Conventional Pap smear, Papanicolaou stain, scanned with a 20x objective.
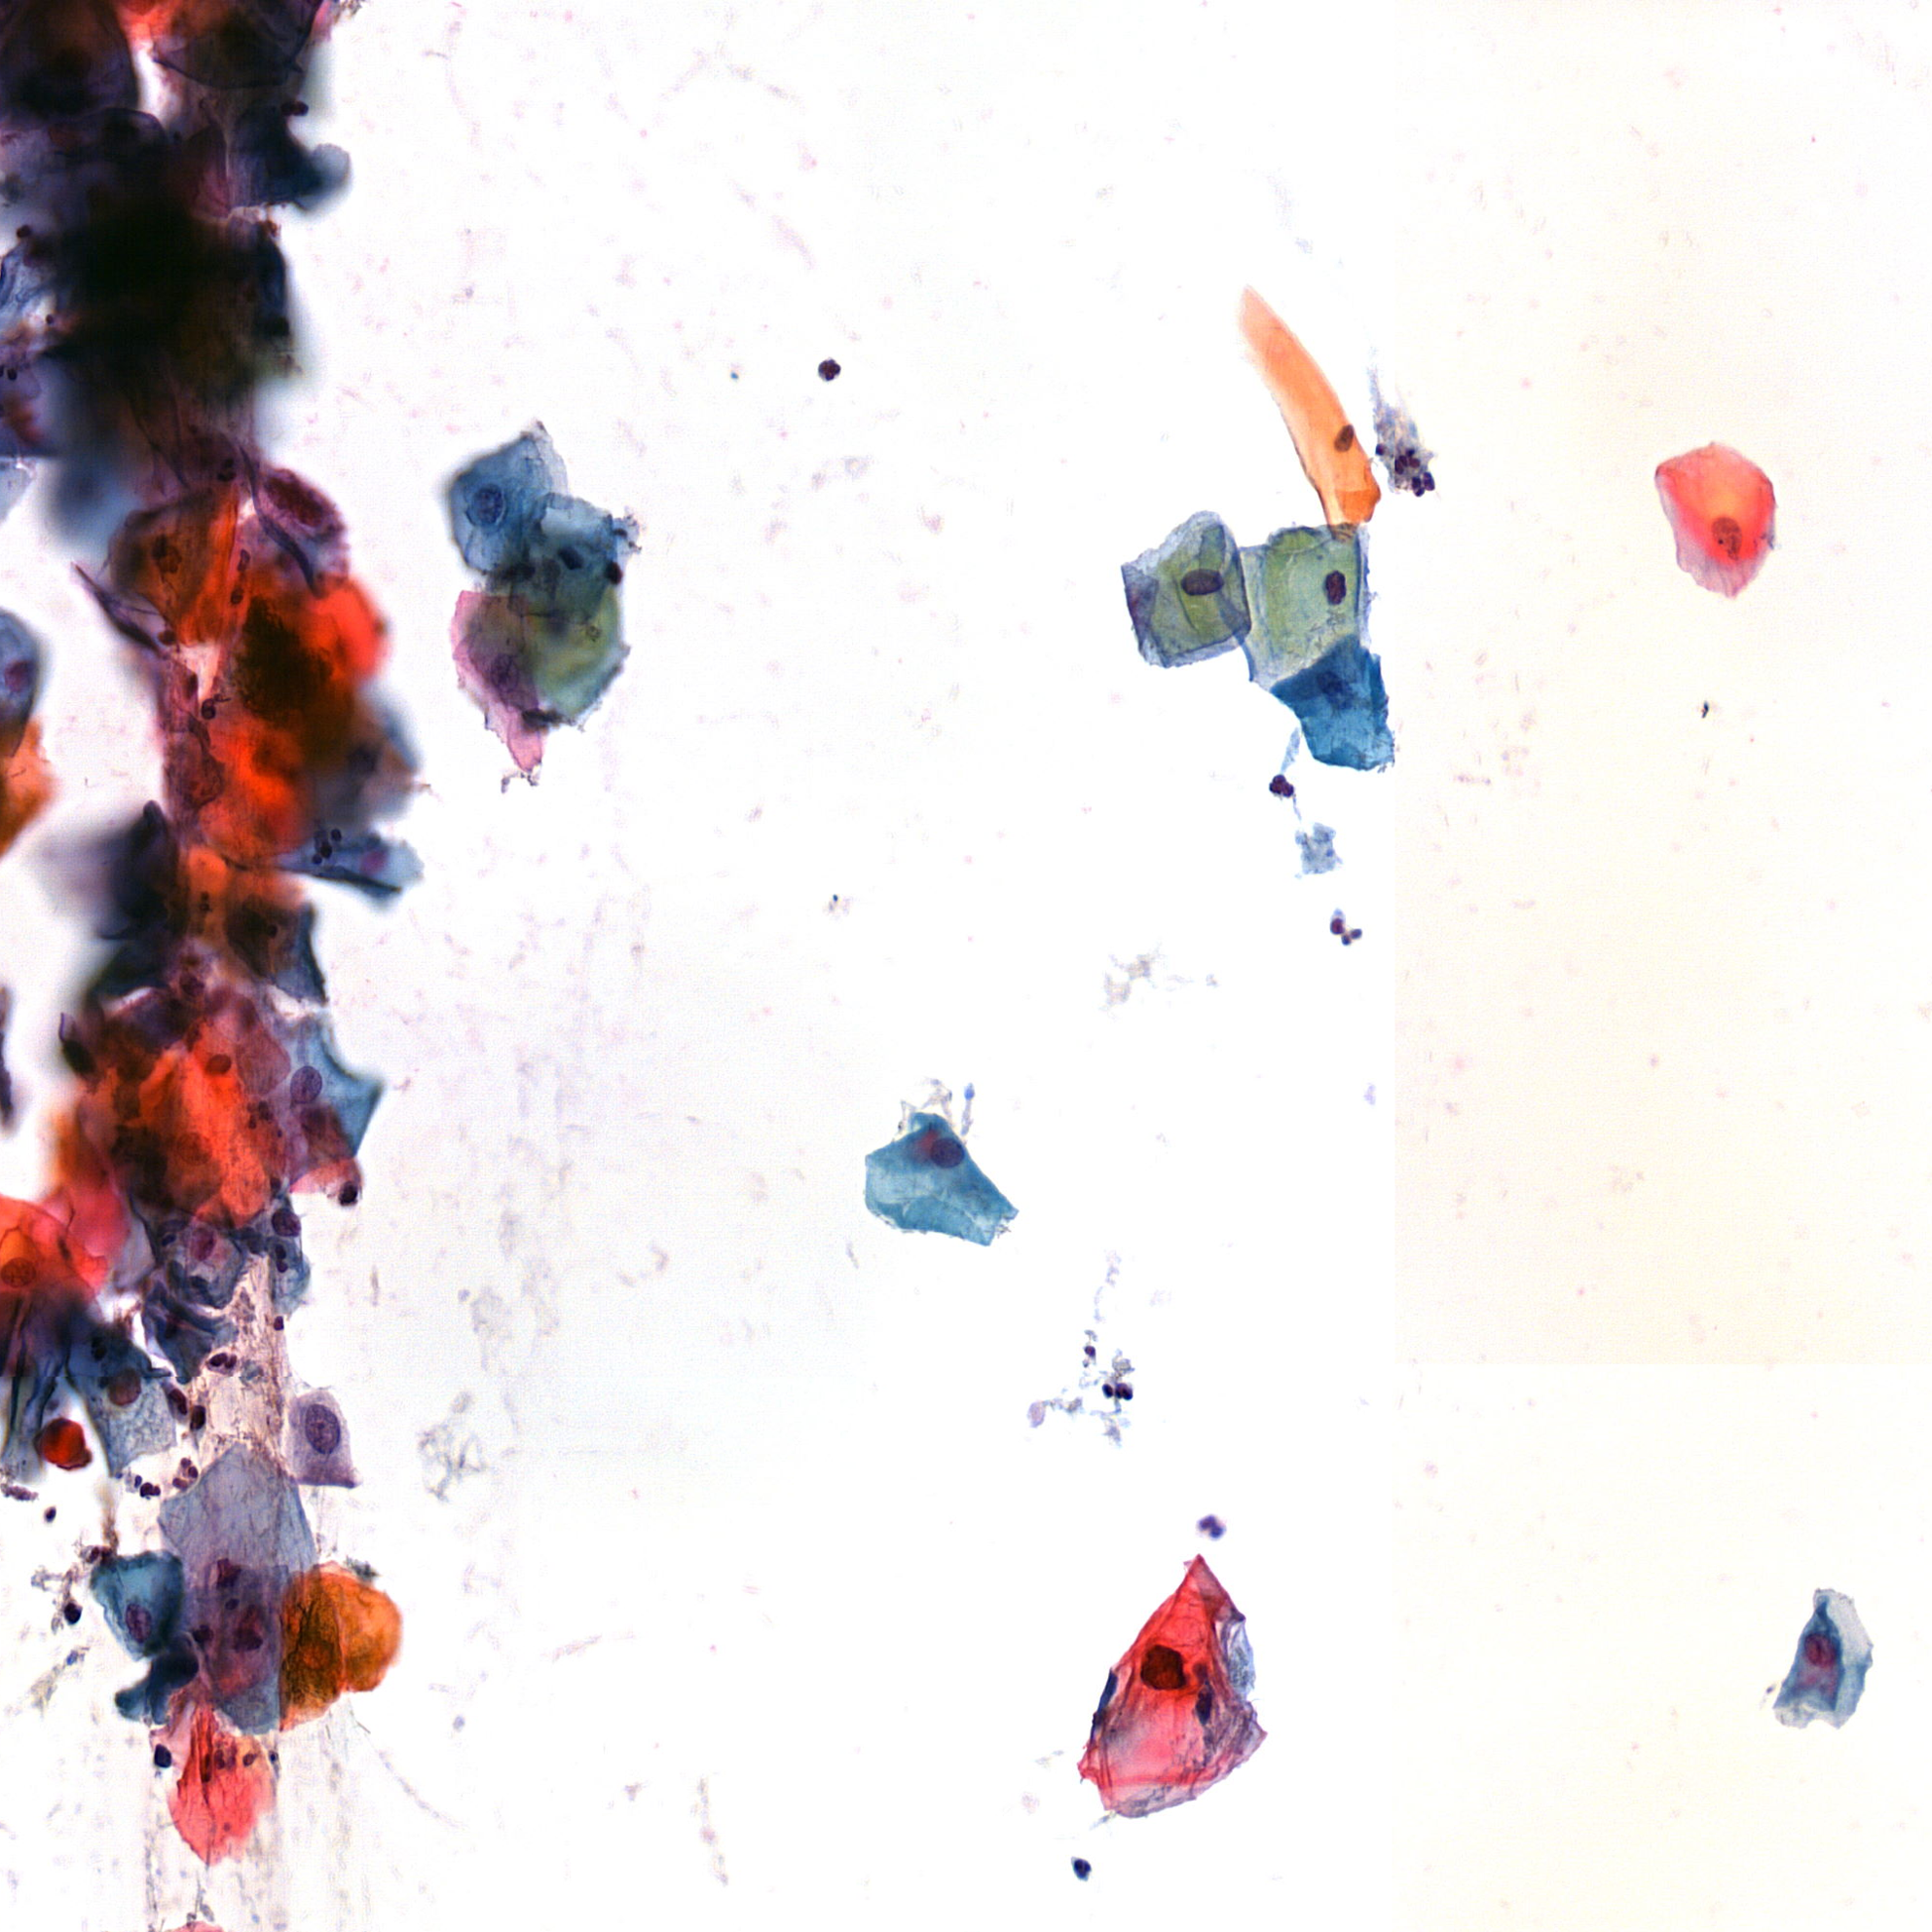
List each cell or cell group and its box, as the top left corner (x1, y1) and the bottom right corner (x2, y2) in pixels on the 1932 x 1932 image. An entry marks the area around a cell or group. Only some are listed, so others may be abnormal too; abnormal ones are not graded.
- x1=1001, y1=1563, x2=1348, y2=1907: abnormal cells (epithelial cell abnormality)